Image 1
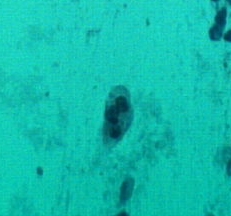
Papanicolaou-stained cervical smear.
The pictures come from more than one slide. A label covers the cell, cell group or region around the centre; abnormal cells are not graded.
Interpretation: not interpretable.
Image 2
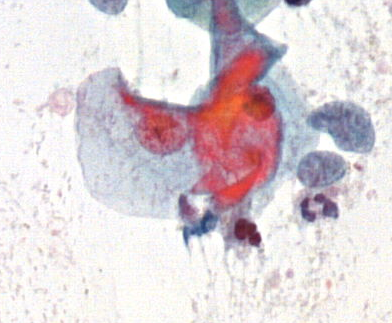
Classified as not interpretable.
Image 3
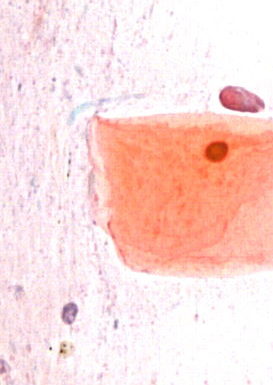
Normal, NILM.
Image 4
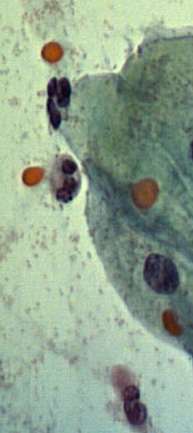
Read as normal, NILM.